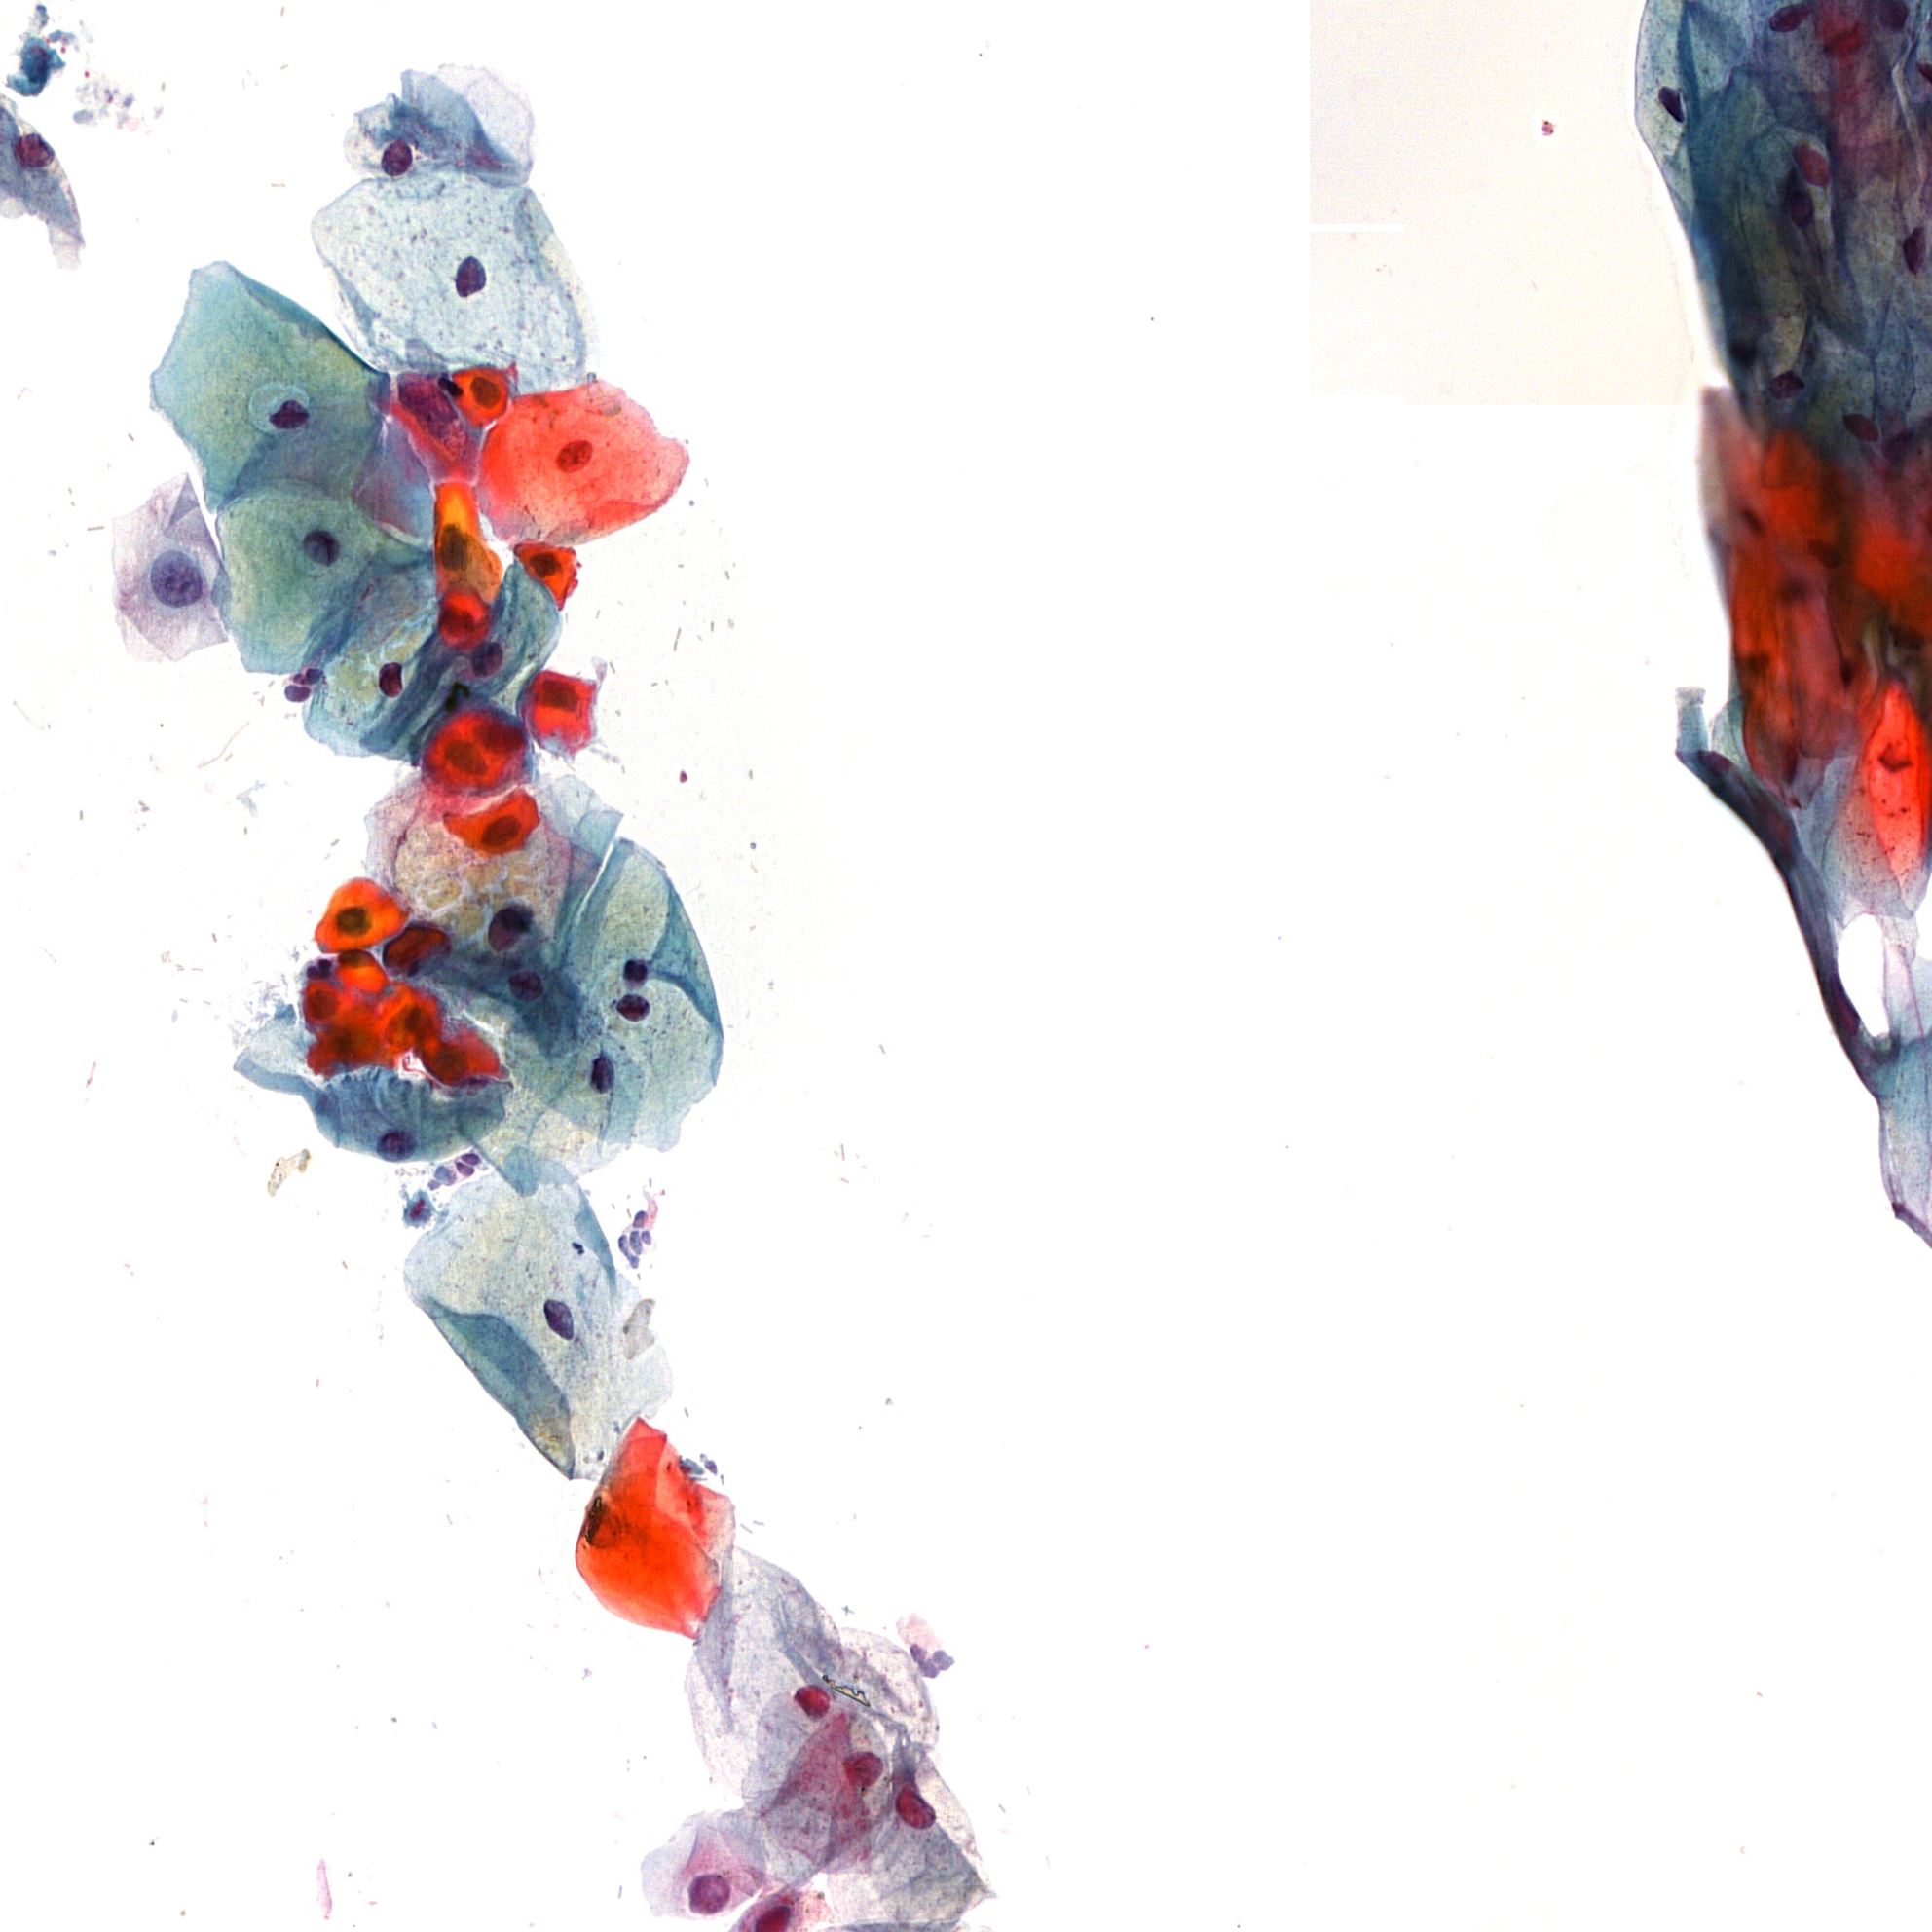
Digitized Pap smear, conventional preparation.
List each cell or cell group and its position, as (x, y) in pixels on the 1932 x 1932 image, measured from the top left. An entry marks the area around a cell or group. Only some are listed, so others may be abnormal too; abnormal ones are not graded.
1. Negative for intraepithelial lesion or malignancy (NILM): (458, 137)
2. Negative for intraepithelial lesion or malignancy (NILM): (1723, 216)
3. Not suitable for evaluation: (1905, 1099)
4. Negative for intraepithelial lesion or malignancy (NILM): (576, 1322)